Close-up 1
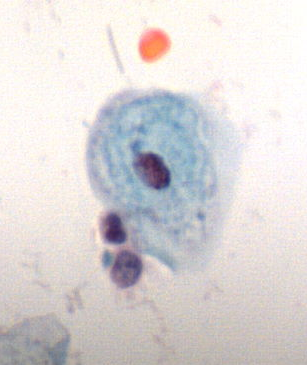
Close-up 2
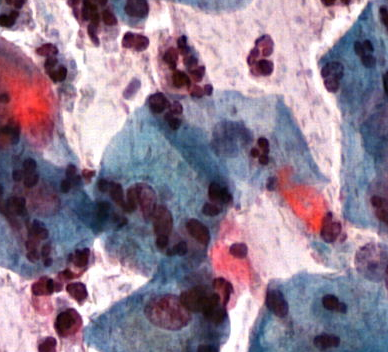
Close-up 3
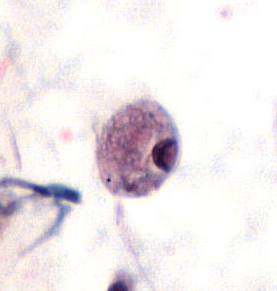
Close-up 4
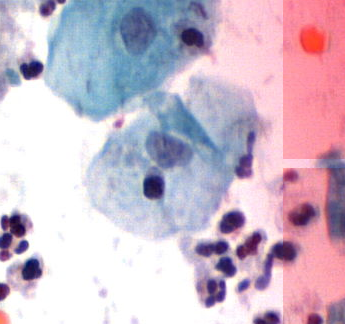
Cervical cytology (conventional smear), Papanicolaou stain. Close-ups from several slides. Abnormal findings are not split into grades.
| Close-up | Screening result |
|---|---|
| 1 | no epithelial abnormality (NILM) |
| 2 | no epithelial abnormality (NILM) |
| 3 | not suitable for evaluation |
| 4 | abnormal cells (epithelial cell abnormality) |